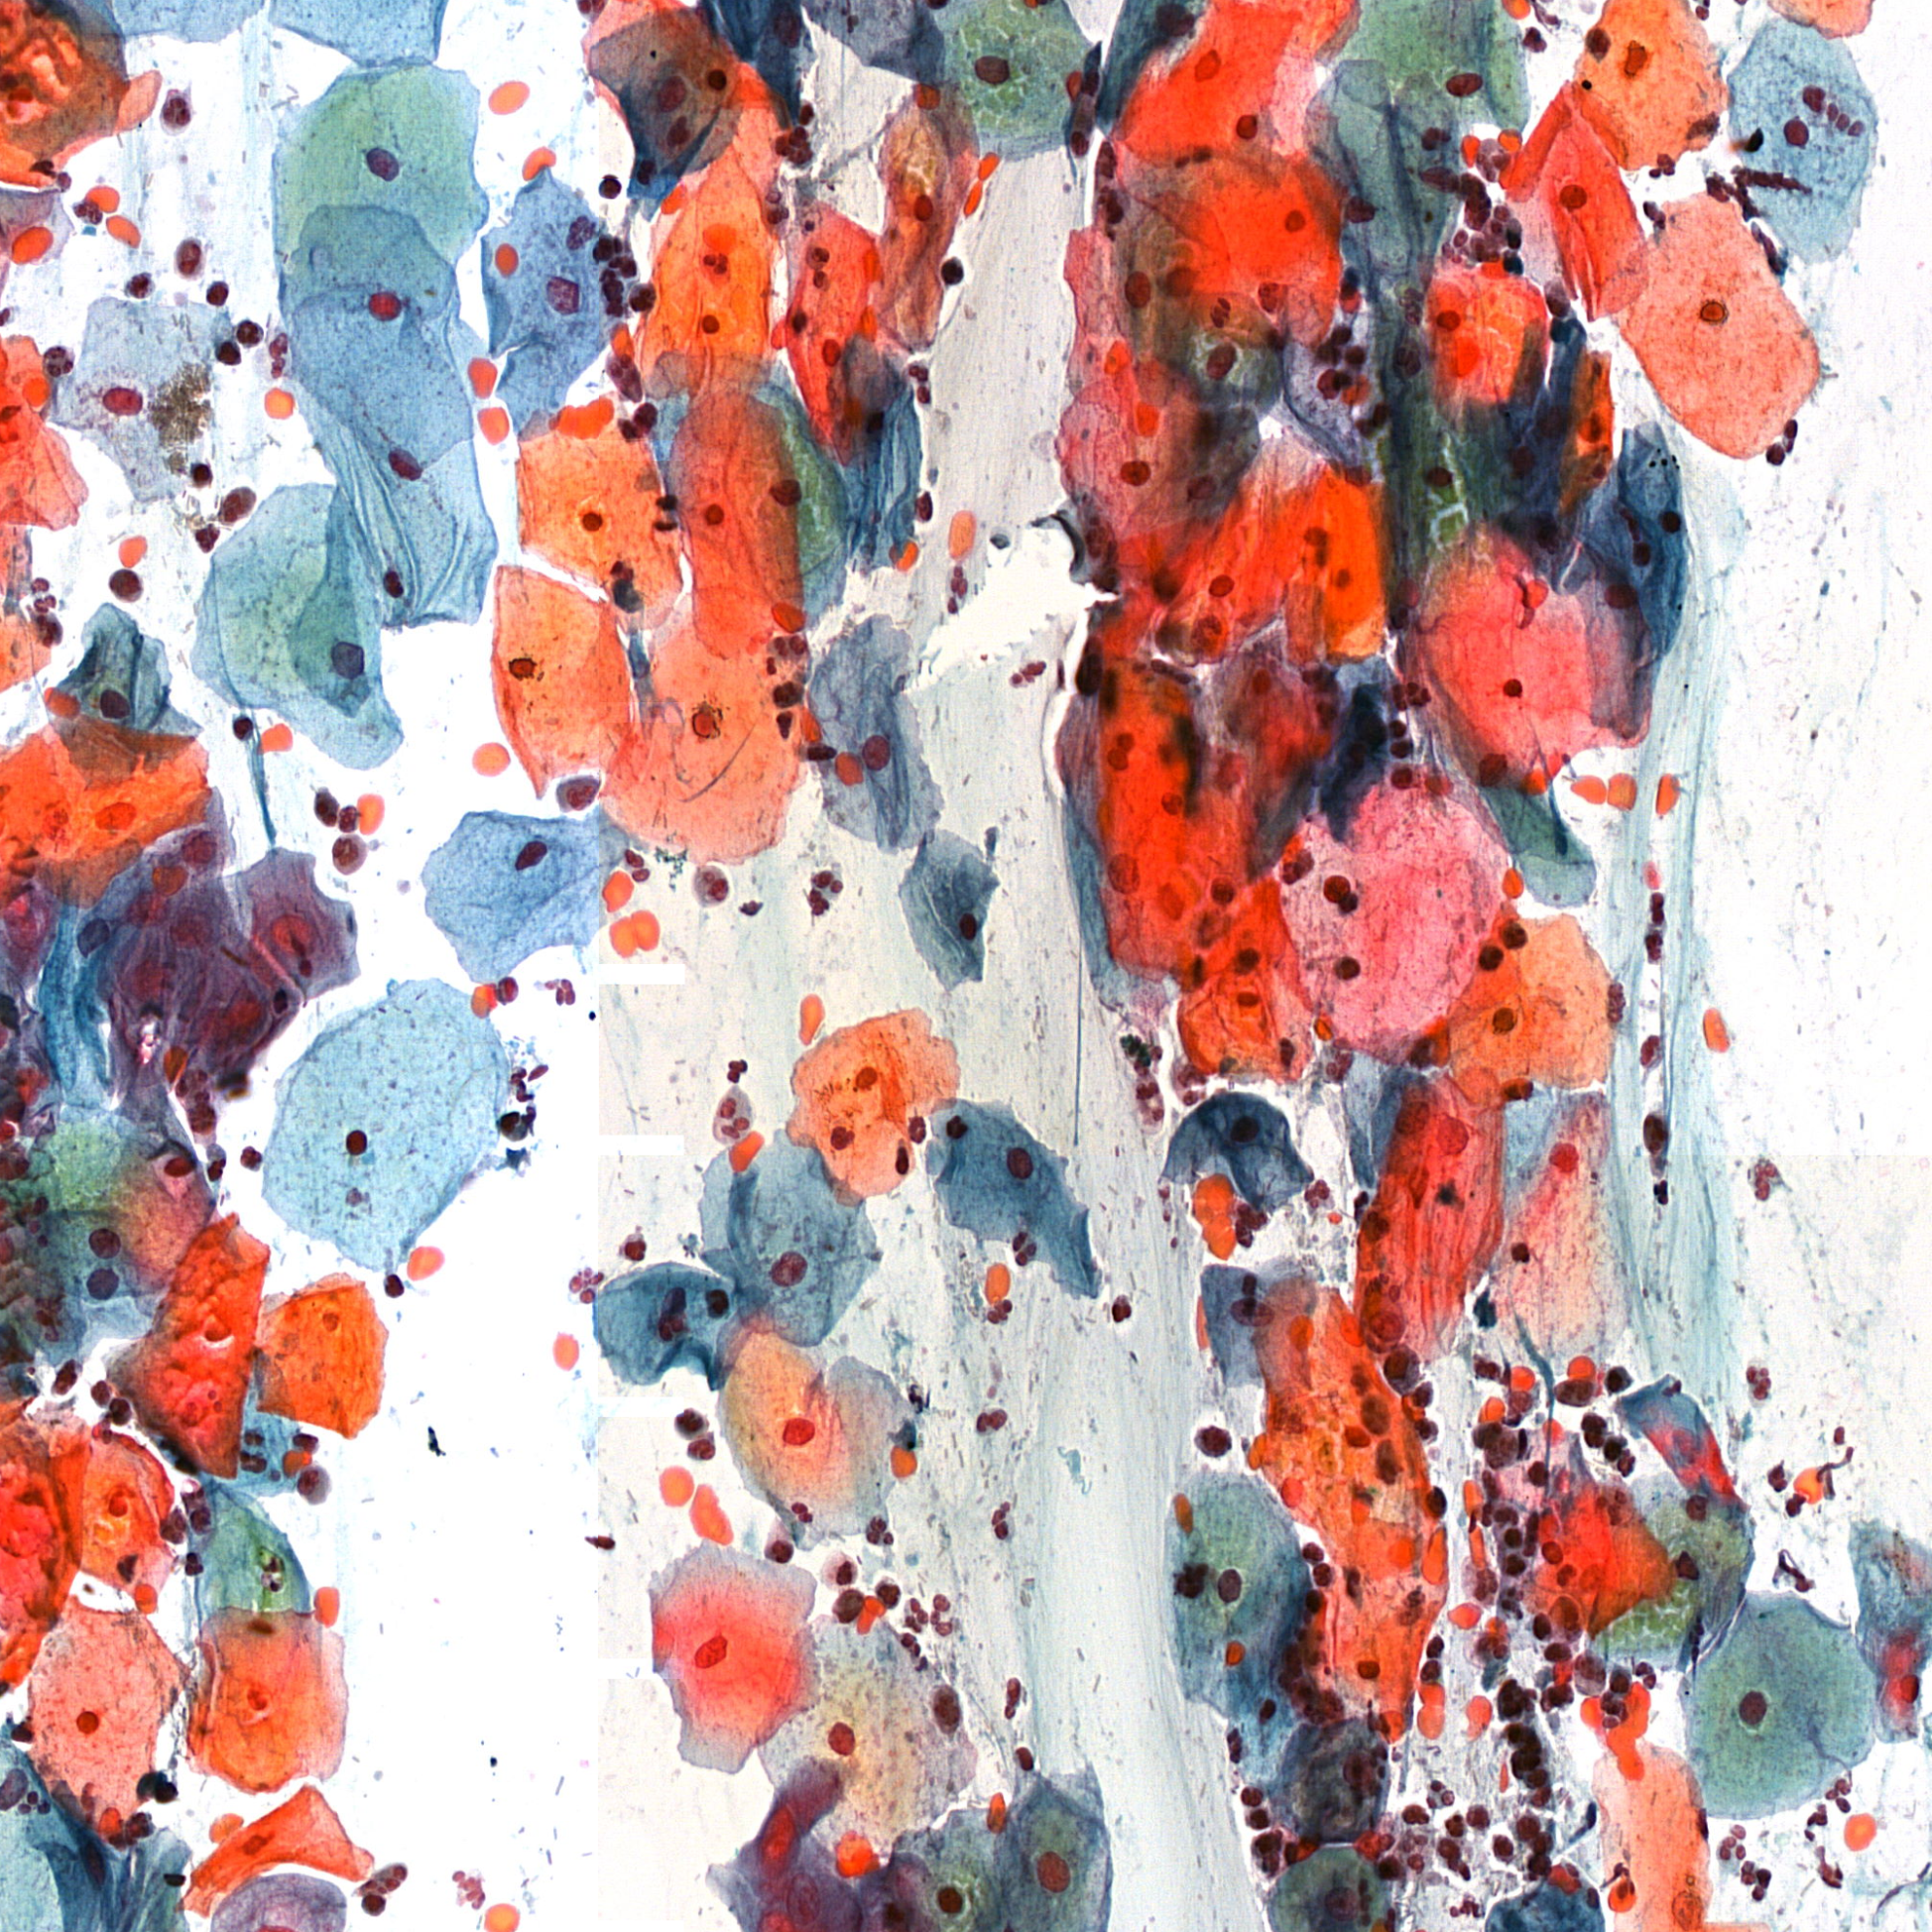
Cervical cytology (conventional smear), Papanicolaou stain.
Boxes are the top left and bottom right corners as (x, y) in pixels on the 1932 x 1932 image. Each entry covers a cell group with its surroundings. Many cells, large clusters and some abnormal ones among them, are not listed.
Normal, NILM: (1204, 0), (1618, 377); (1447, 357), (1776, 823); (0, 525), (286, 866); (816, 751), (1077, 1072)